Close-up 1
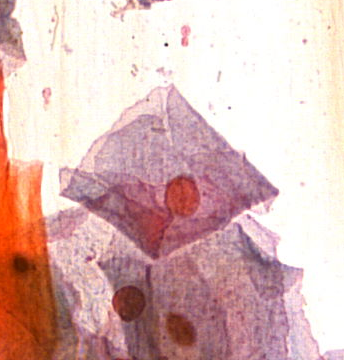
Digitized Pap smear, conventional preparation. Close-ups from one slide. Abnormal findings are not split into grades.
Read as negative for intraepithelial lesion or malignancy (NILM).
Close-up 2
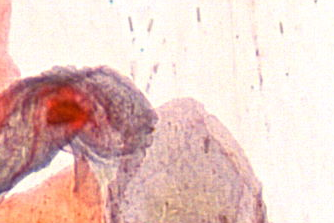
Seen here: negative for intraepithelial lesion or malignancy (NILM).
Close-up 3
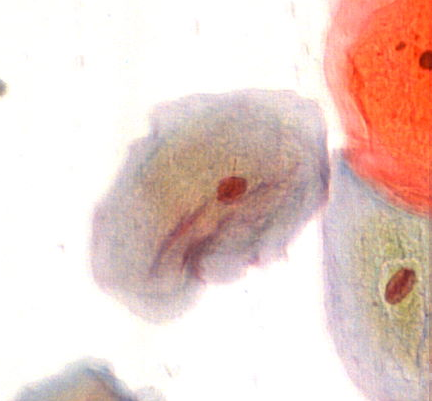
Read as negative for intraepithelial lesion or malignancy (NILM).
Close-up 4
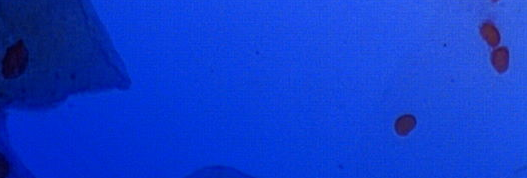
Interpretation: not interpretable.
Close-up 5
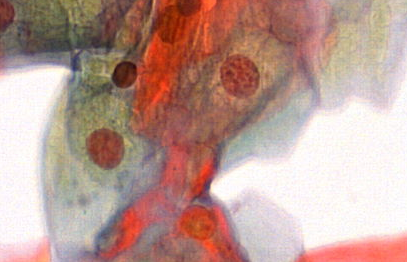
Negative for intraepithelial lesion or malignancy (NILM).
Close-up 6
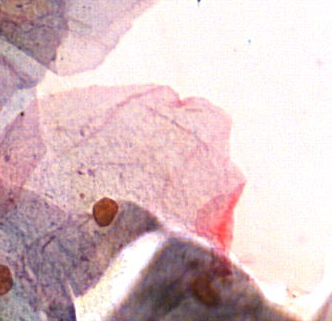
Negative for intraepithelial lesion or malignancy (NILM).